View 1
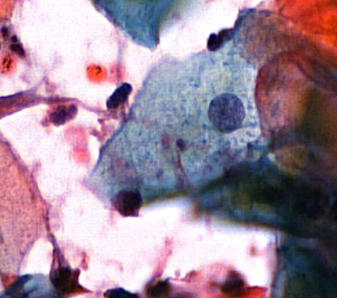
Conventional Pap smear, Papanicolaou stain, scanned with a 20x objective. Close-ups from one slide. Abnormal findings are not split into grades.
{"screening_result": "normal cells (NILM)"}
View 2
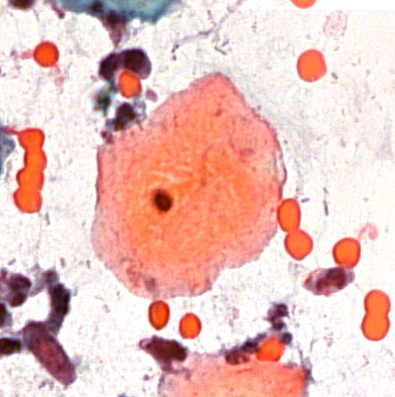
{"screening_result": "normal cells (NILM)"}
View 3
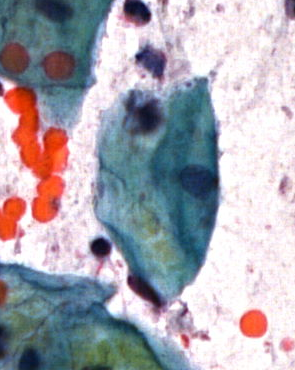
{"screening_result": "normal cells (NILM)"}
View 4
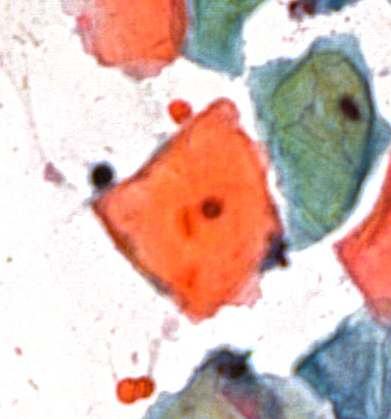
{"screening_result": "normal cells (NILM)"}